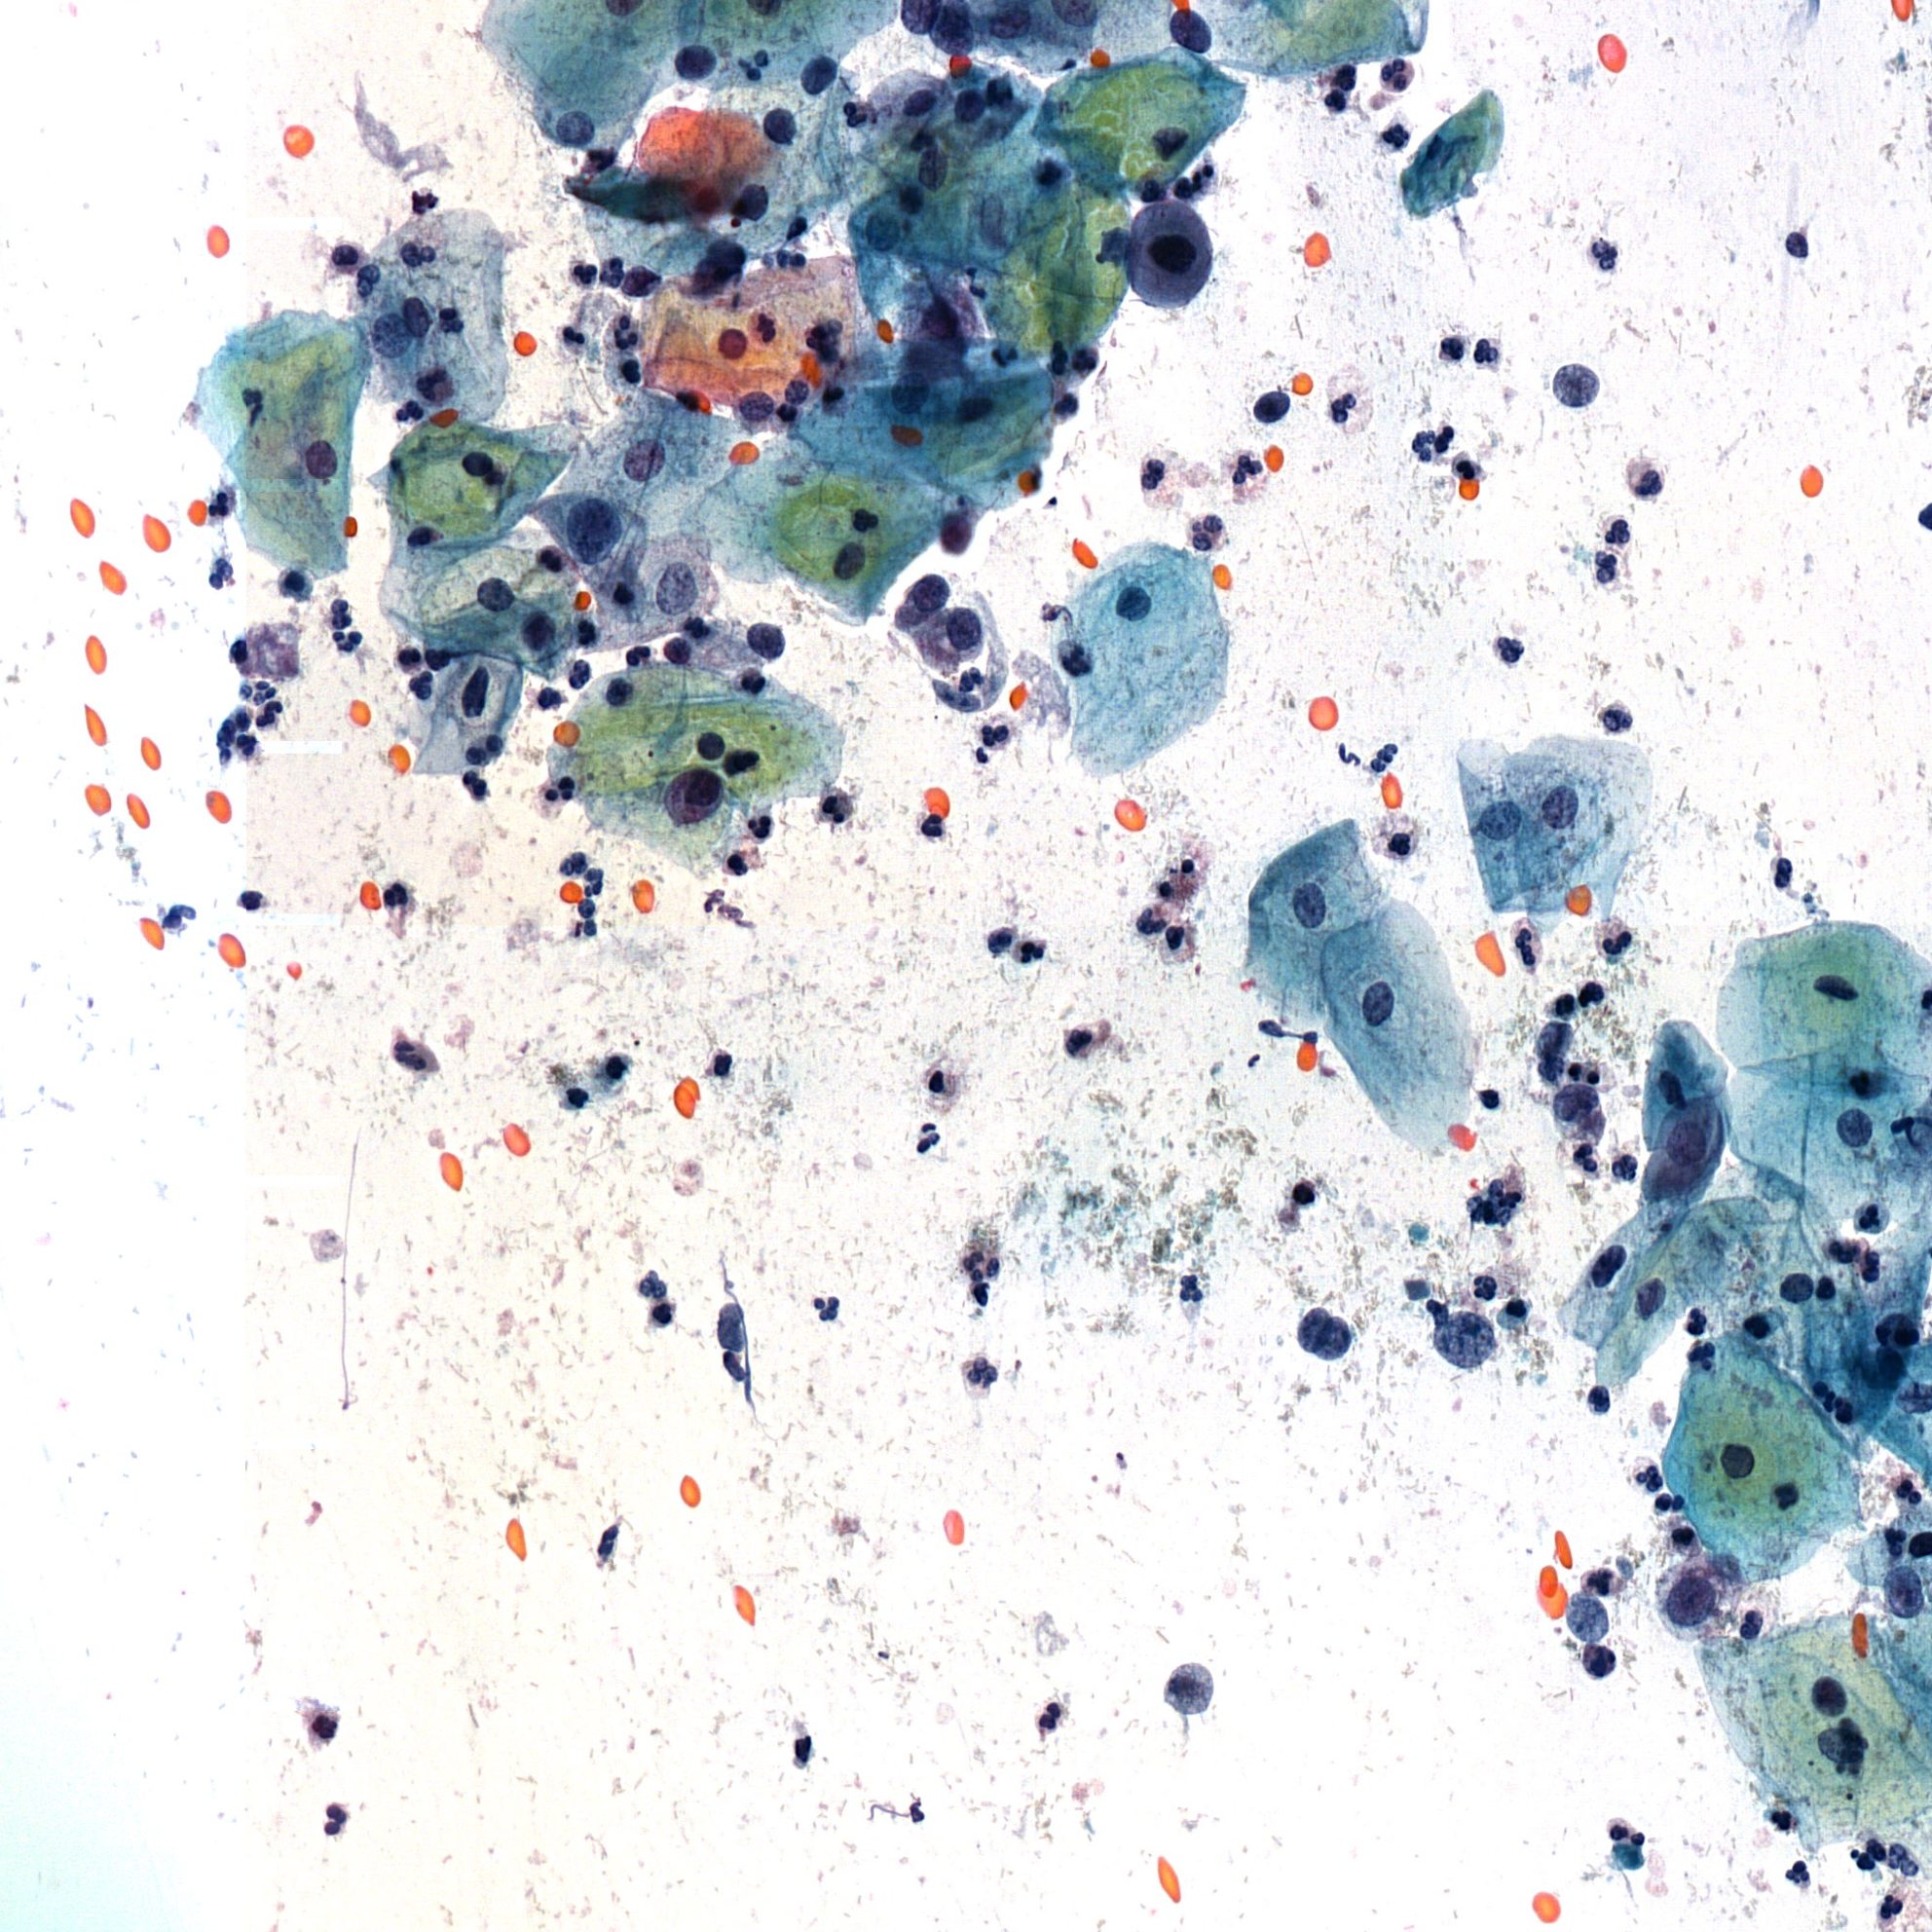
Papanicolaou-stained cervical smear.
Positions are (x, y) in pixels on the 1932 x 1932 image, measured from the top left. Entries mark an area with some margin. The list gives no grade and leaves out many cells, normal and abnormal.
Normal, NILM at (1319, 40)
Abnormal epithelial cells at (1148, 261)
Normal, NILM at (1135, 654)
Abnormal epithelial cells at (493, 679)
Normal, NILM at (1542, 840)
Normal, NILM at (1359, 987)